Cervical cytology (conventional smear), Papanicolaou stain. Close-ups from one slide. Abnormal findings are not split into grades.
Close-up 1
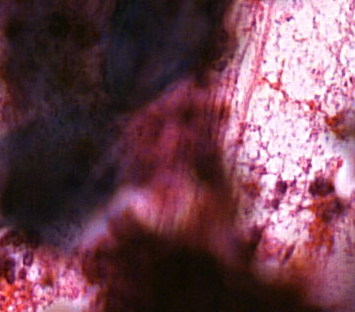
Interpretation: unsuitable for assessment.
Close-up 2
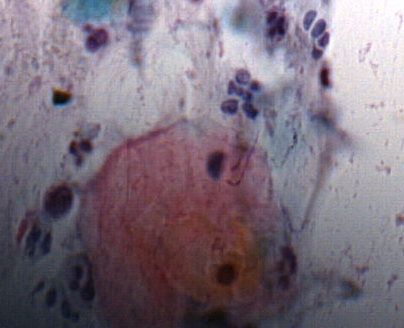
Classified as unsuitable for assessment.
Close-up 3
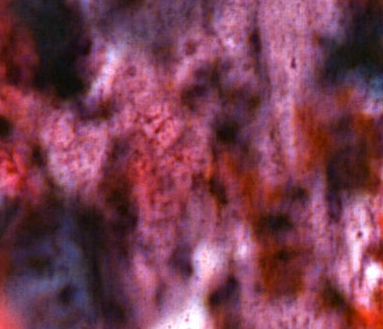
Classified as unsuitable for assessment.
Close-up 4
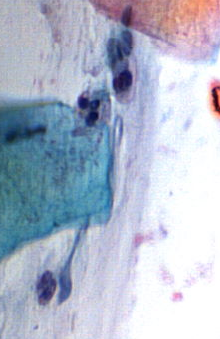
Classified as unsuitable for assessment.